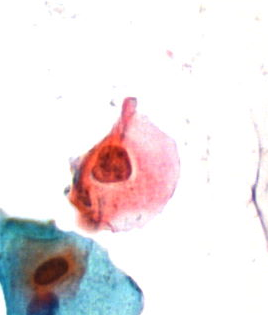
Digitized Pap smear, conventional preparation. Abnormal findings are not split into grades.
{"screening_result": "abnormal cells (epithelial cell abnormality)"}